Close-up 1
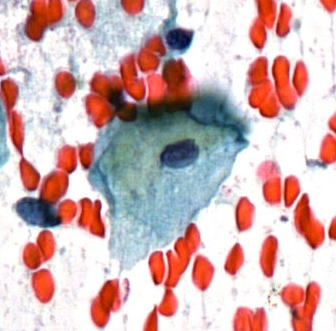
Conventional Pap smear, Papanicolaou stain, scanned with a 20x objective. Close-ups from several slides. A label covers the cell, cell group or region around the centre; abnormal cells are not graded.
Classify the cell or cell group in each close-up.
Interpretation: normal cells (NILM).
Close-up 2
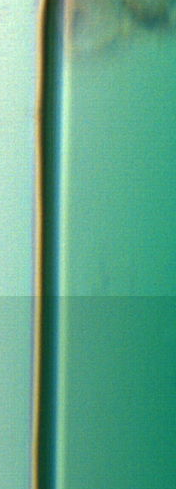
Seen here: unsuitable for assessment.
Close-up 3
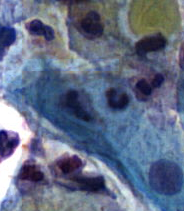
Normal cells (NILM).
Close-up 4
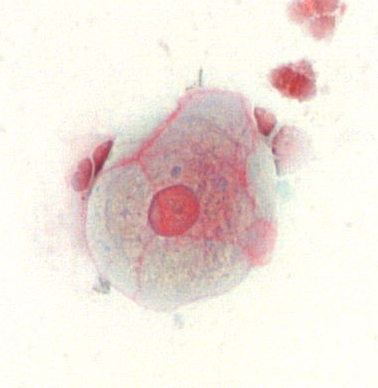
Seen here: normal cells (NILM).
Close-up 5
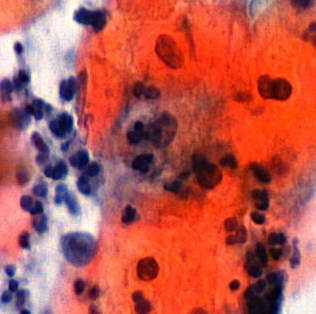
Unsuitable for assessment.
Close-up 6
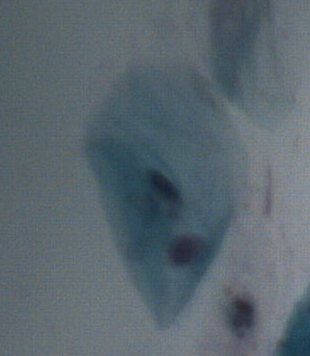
Interpretation: normal cells (NILM).
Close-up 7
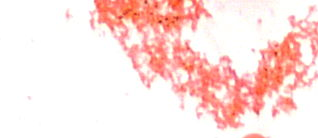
Classified as unsuitable for assessment.
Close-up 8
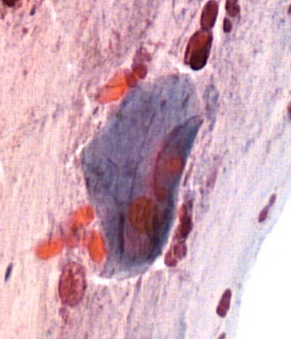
Seen here: normal cells (NILM).